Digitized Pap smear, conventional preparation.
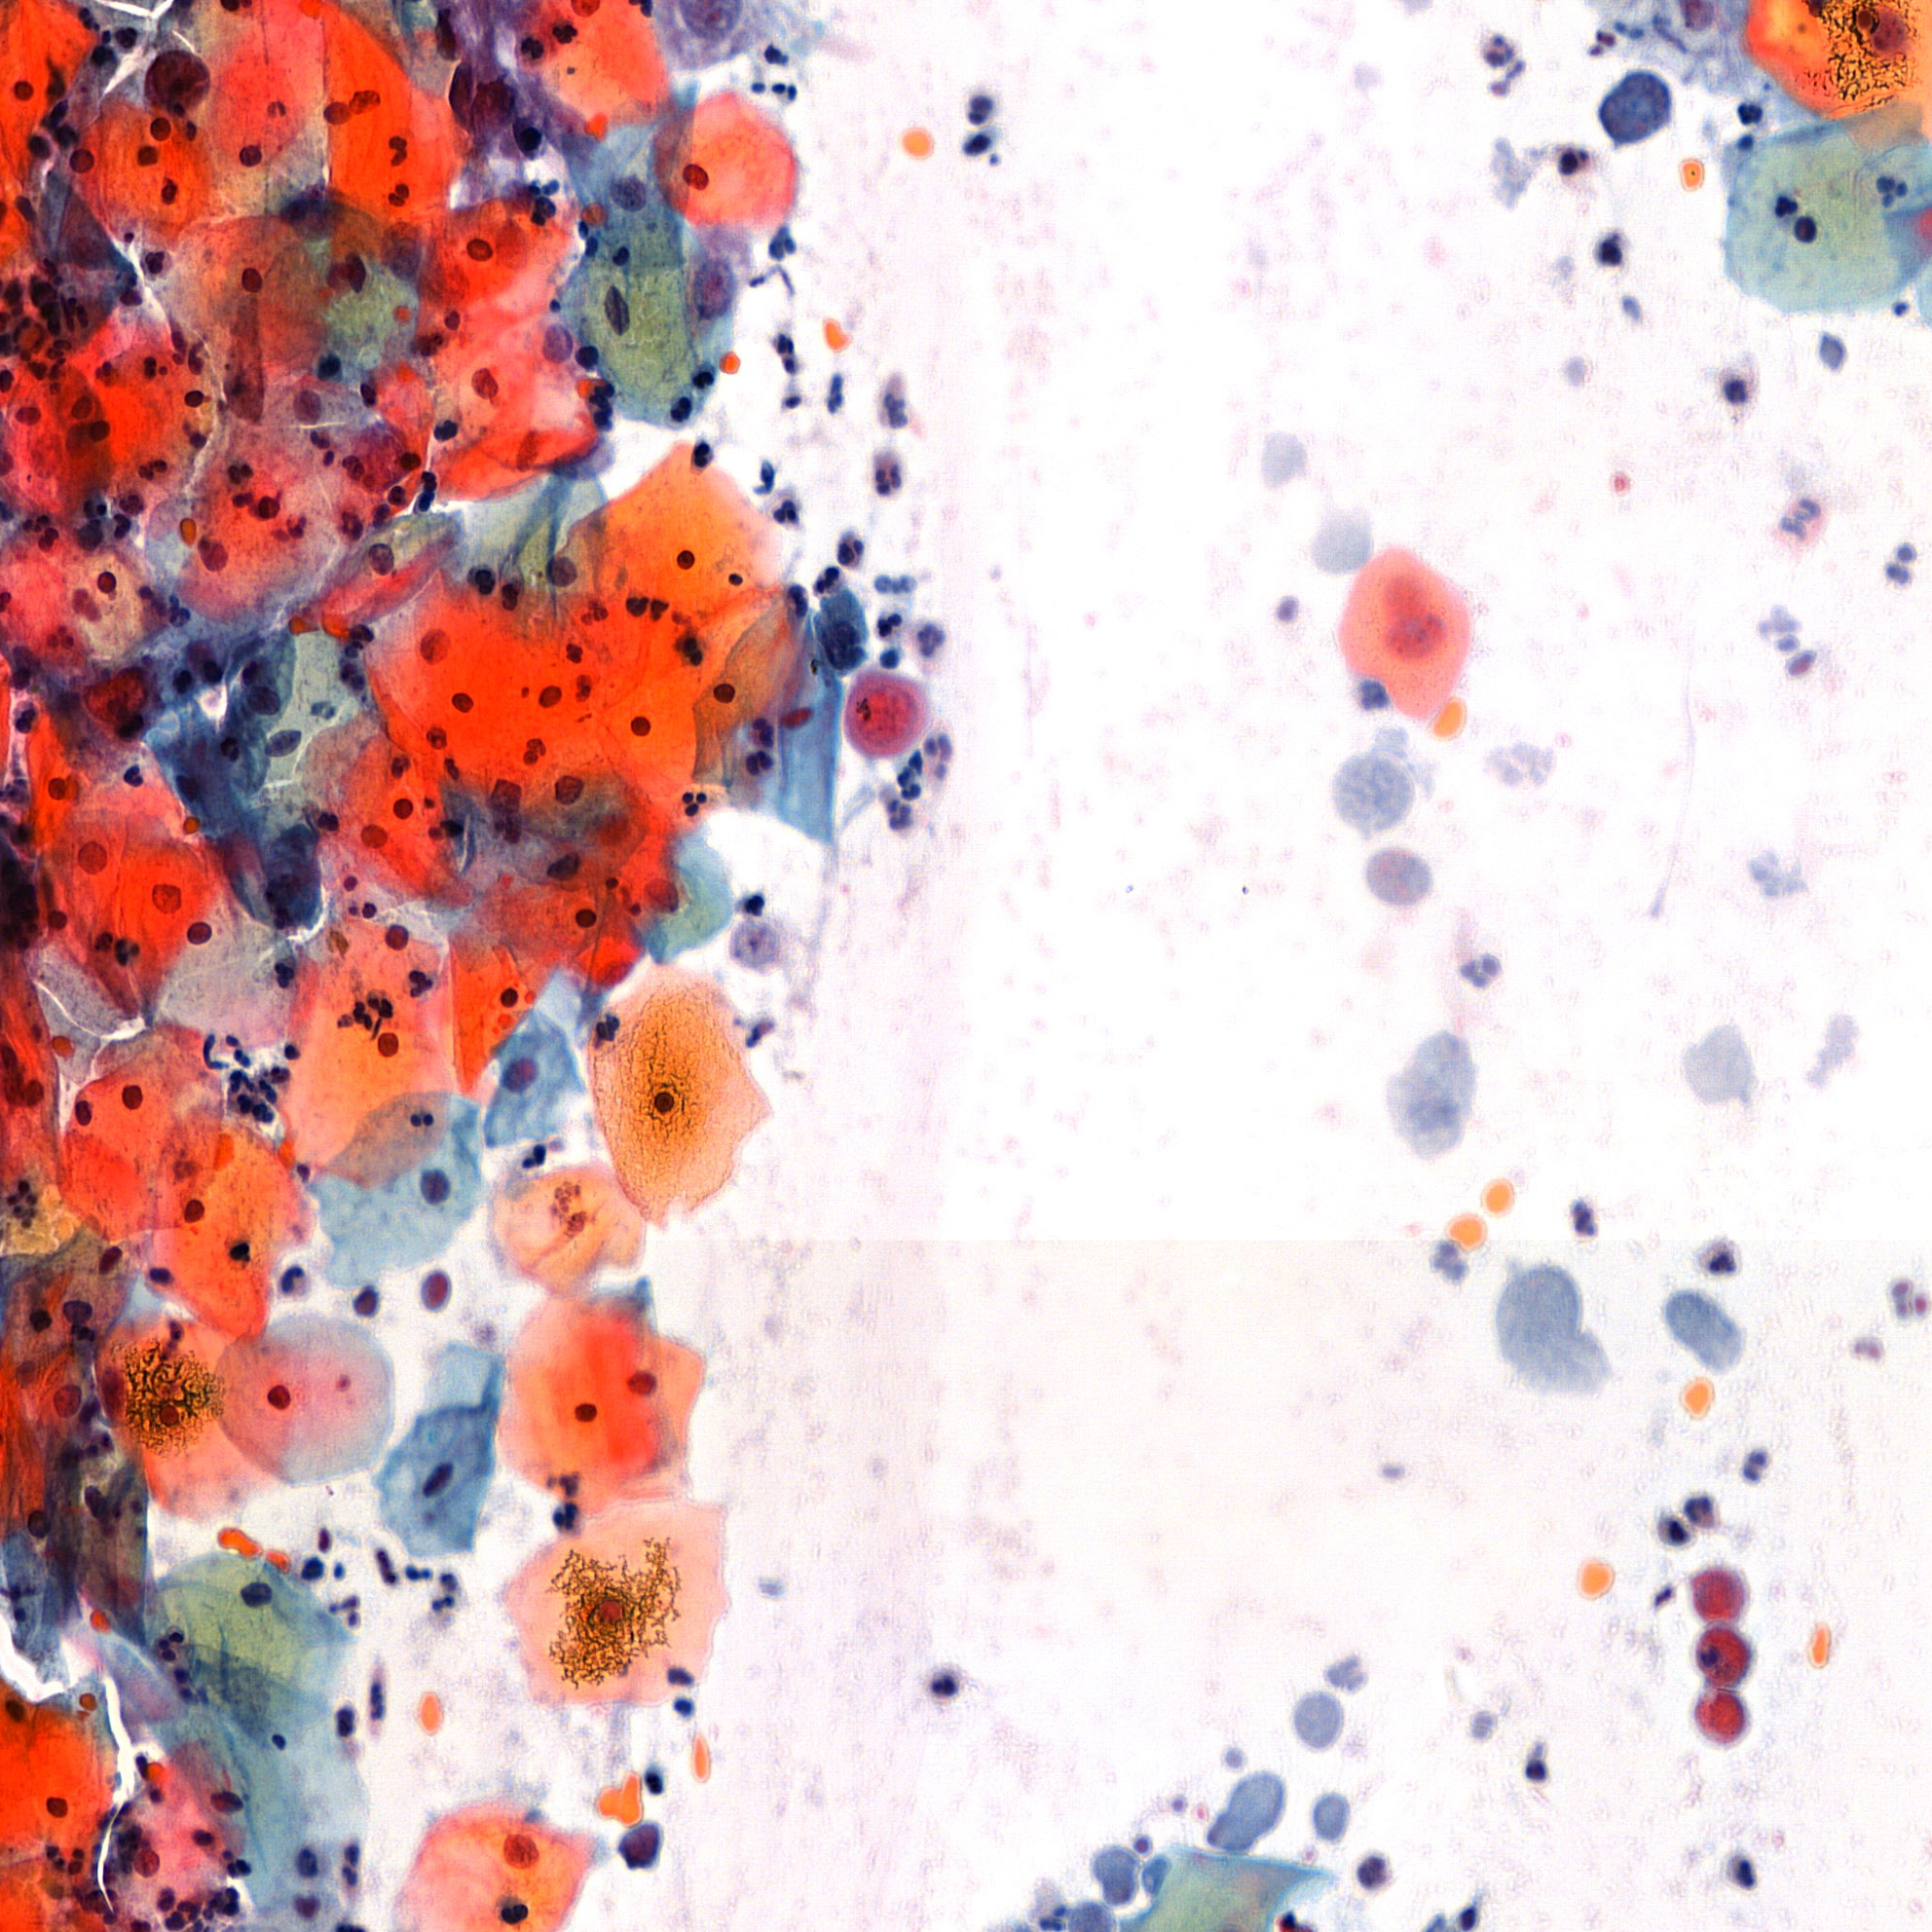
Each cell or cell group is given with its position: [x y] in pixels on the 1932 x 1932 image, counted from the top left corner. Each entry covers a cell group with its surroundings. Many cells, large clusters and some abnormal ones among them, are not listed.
Normal cells (NILM) at [1797 208]
Normal cells (NILM) at [641 266]
Not interpretable at [687 862]
Normal cells (NILM) at [539 868]
Normal cells (NILM) at [228 976]
Normal cells (NILM) at [93 1293]
Not interpretable at [1552 1328]
Normal cells (NILM) at [308 1402]
Normal cells (NILM) at [445 1453]